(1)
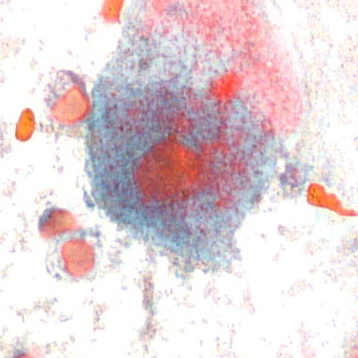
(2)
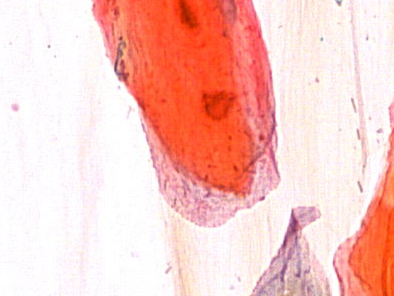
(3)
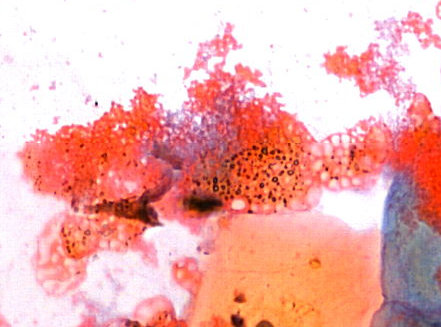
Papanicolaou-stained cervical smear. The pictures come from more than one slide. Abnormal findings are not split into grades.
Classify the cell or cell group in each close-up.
Image 1: unsuitable for assessment
Image 2: no epithelial abnormality (NILM)
Image 3: unsuitable for assessment